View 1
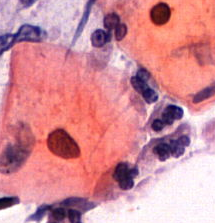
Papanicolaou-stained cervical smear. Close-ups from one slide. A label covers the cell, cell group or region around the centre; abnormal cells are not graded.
{"screening_result": "normal cells (NILM)"}
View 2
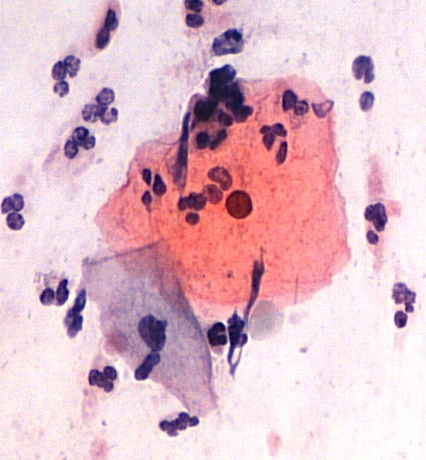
{"screening_result": "normal cells (NILM)"}
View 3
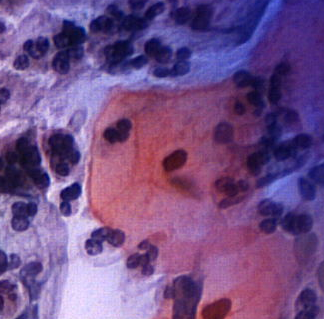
{"screening_result": "normal cells (NILM)"}
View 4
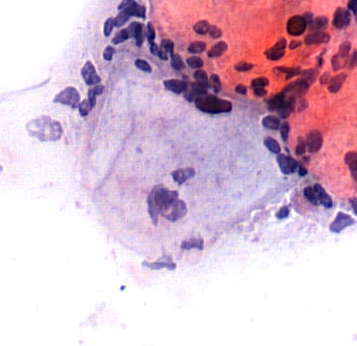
{"screening_result": "normal cells (NILM)"}
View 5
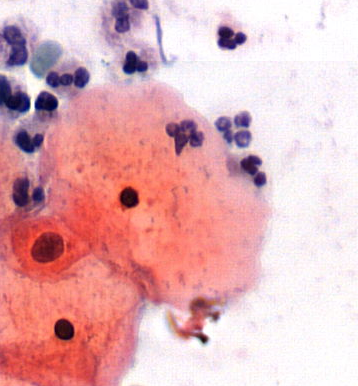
{"screening_result": "normal cells (NILM)"}
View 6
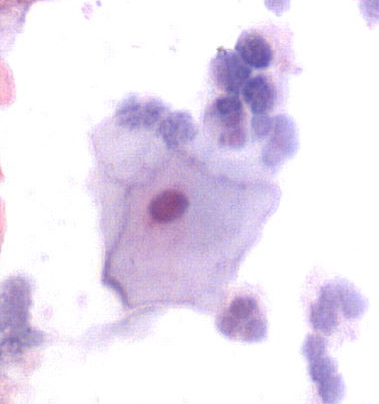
{"screening_result": "normal cells (NILM)"}